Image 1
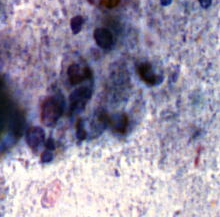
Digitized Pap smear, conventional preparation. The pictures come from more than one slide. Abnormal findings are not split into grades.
Interpretation: not suitable for evaluation.
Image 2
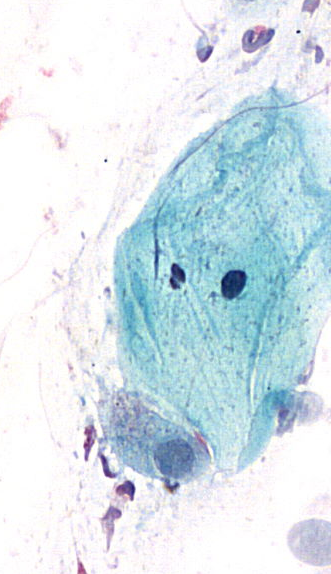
Interpretation: normal, NILM.
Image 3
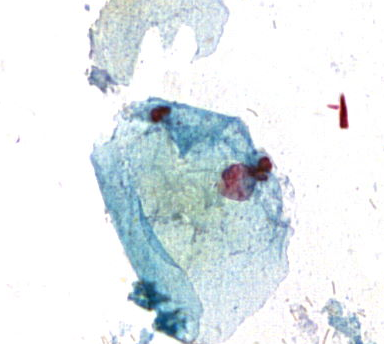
Interpretation: normal, NILM.
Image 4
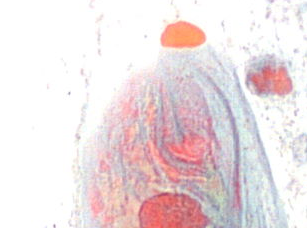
Classified as abnormal cells (epithelial cell abnormality).
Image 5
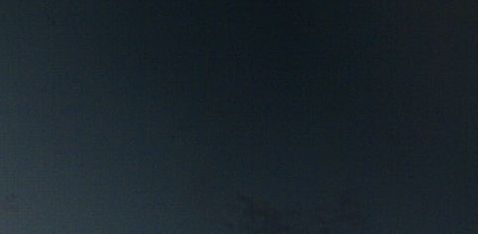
Interpretation: not suitable for evaluation.
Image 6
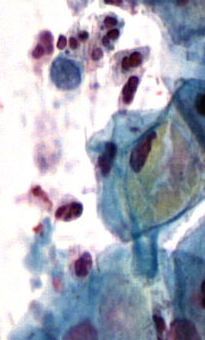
Seen here: normal, NILM.
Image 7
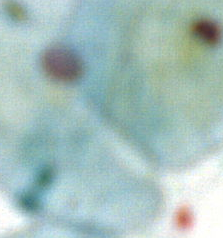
Not suitable for evaluation.
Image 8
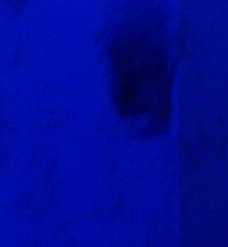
Interpretation: not suitable for evaluation.